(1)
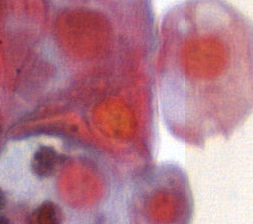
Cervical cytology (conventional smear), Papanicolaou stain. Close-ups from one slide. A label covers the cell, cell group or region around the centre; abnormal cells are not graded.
Epithelial cell abnormality.
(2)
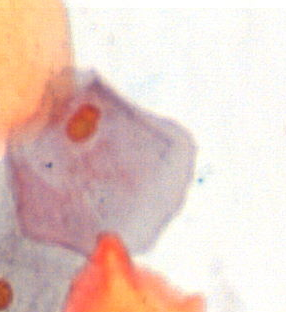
Interpretation: no epithelial abnormality (NILM).
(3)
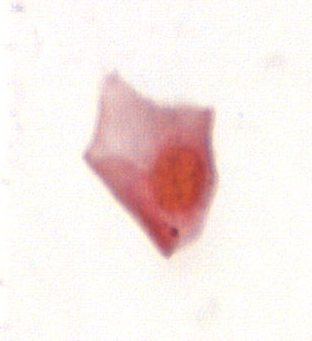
Epithelial cell abnormality.